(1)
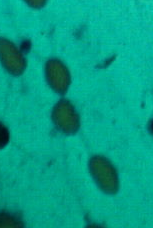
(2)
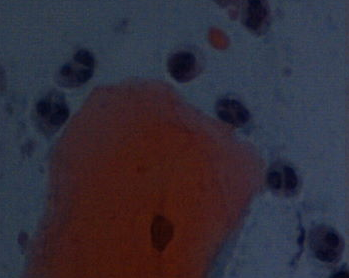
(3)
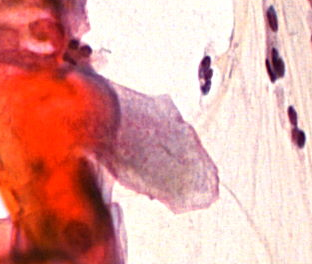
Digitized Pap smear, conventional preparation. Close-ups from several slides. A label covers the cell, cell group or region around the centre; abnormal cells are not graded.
Image 1: not suitable for evaluation
Image 2: not suitable for evaluation
Image 3: not suitable for evaluation